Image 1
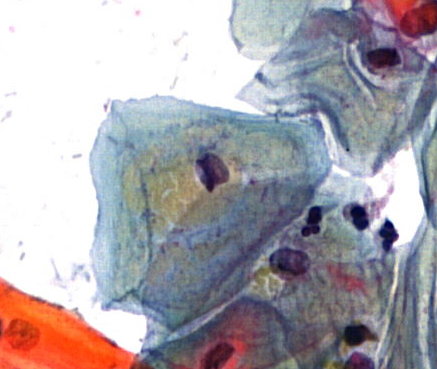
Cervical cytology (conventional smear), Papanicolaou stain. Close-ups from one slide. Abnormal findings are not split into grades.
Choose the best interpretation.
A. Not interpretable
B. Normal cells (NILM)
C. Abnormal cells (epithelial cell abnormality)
B. Normal cells (NILM)
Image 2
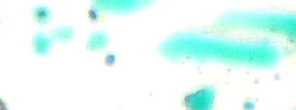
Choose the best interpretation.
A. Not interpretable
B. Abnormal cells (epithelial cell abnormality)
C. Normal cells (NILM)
A. Not interpretable